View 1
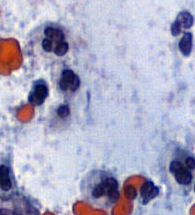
Conventional Pap smear, Papanicolaou stain, scanned with a 20x objective.
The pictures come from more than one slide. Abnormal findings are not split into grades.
Interpretation: not interpretable.
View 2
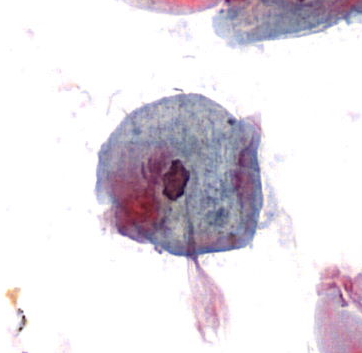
Negative for intraepithelial lesion or malignancy (NILM).
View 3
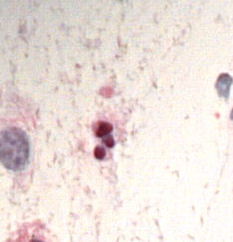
Seen here: not interpretable.
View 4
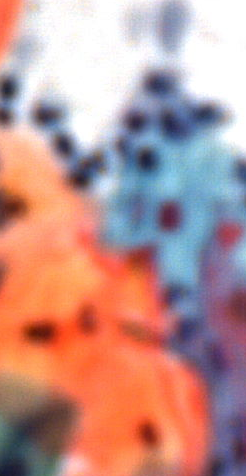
Classified as not interpretable.
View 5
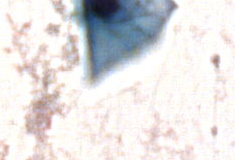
Read as not interpretable.
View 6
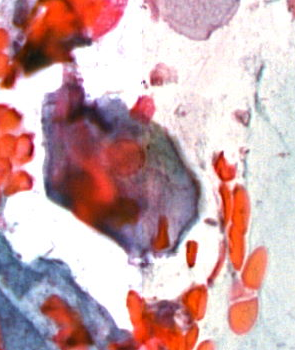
Interpretation: negative for intraepithelial lesion or malignancy (NILM).
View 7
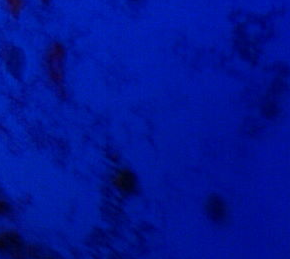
Interpretation: not interpretable.
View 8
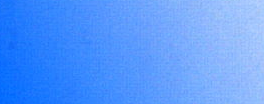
Read as not interpretable.